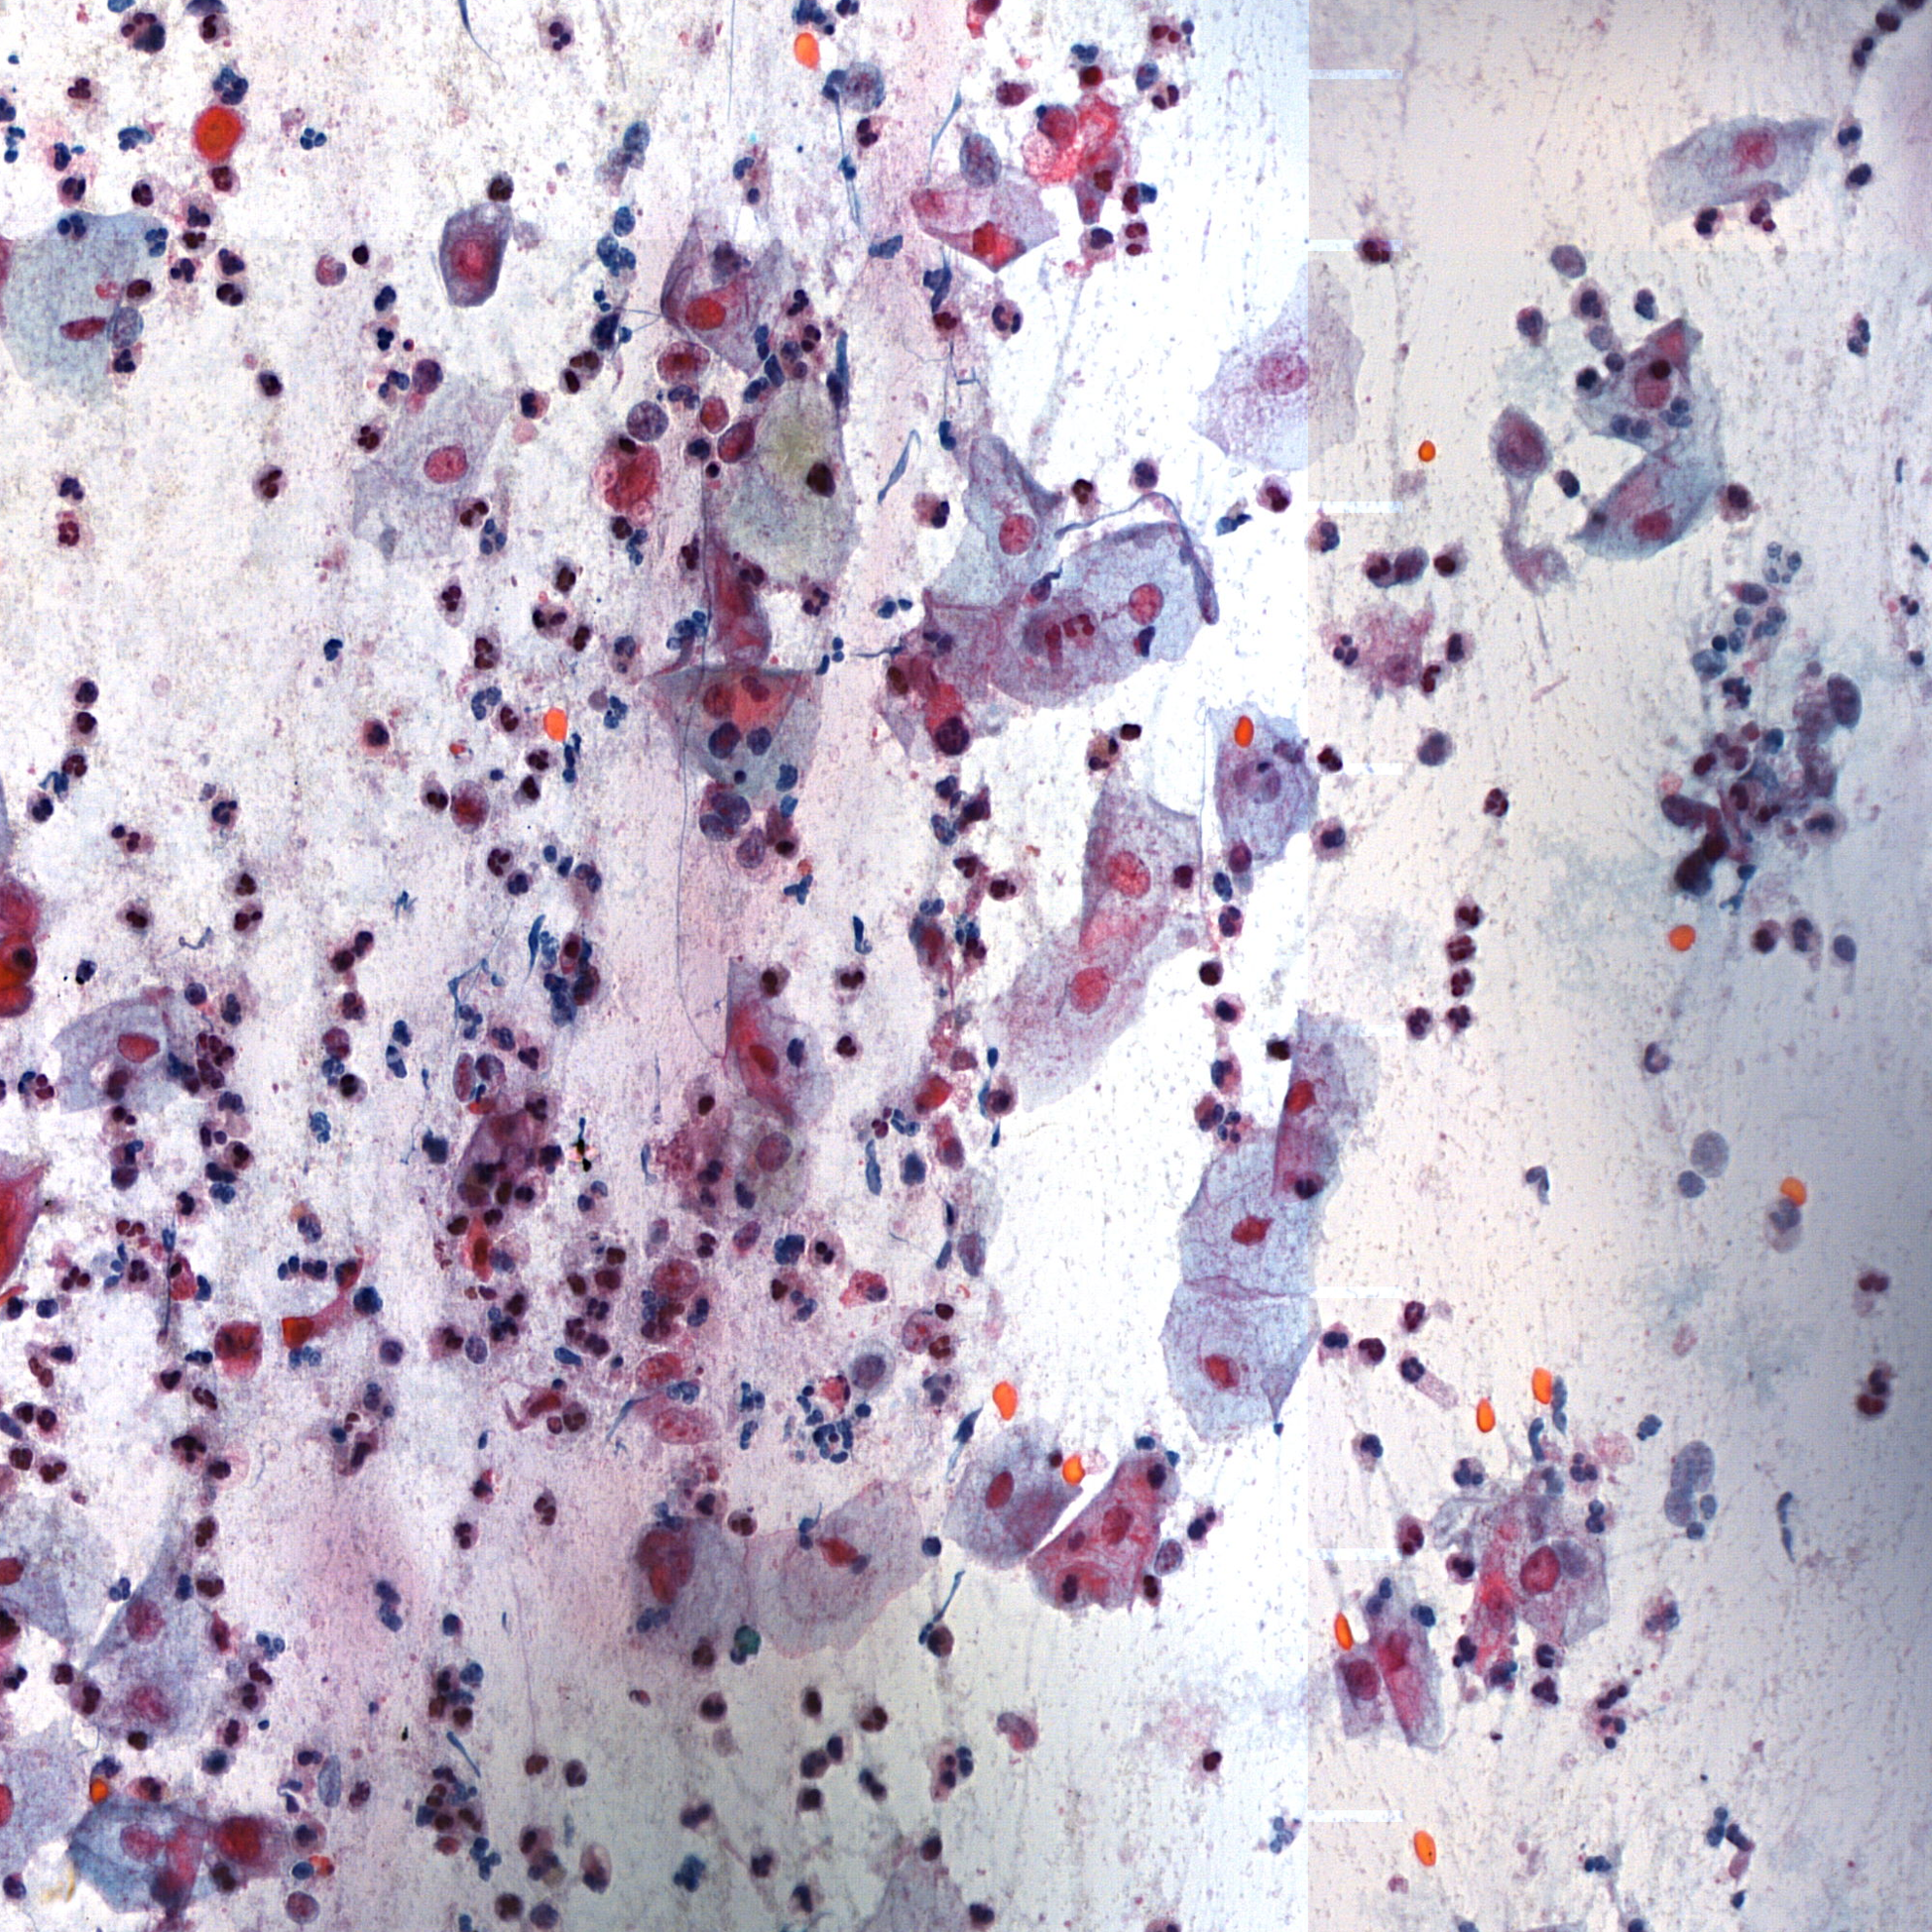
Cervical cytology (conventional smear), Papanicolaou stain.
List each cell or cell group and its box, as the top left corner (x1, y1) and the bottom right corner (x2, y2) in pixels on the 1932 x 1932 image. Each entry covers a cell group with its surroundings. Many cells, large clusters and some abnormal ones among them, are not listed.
Epithelial cell abnormality: x1=943, y1=838, x2=1240, y2=1088
Unsuitable for assessment: x1=466, y1=635, x2=712, y2=870; x1=623, y1=844, x2=898, y2=1101; x1=203, y1=1645, x2=477, y2=1888